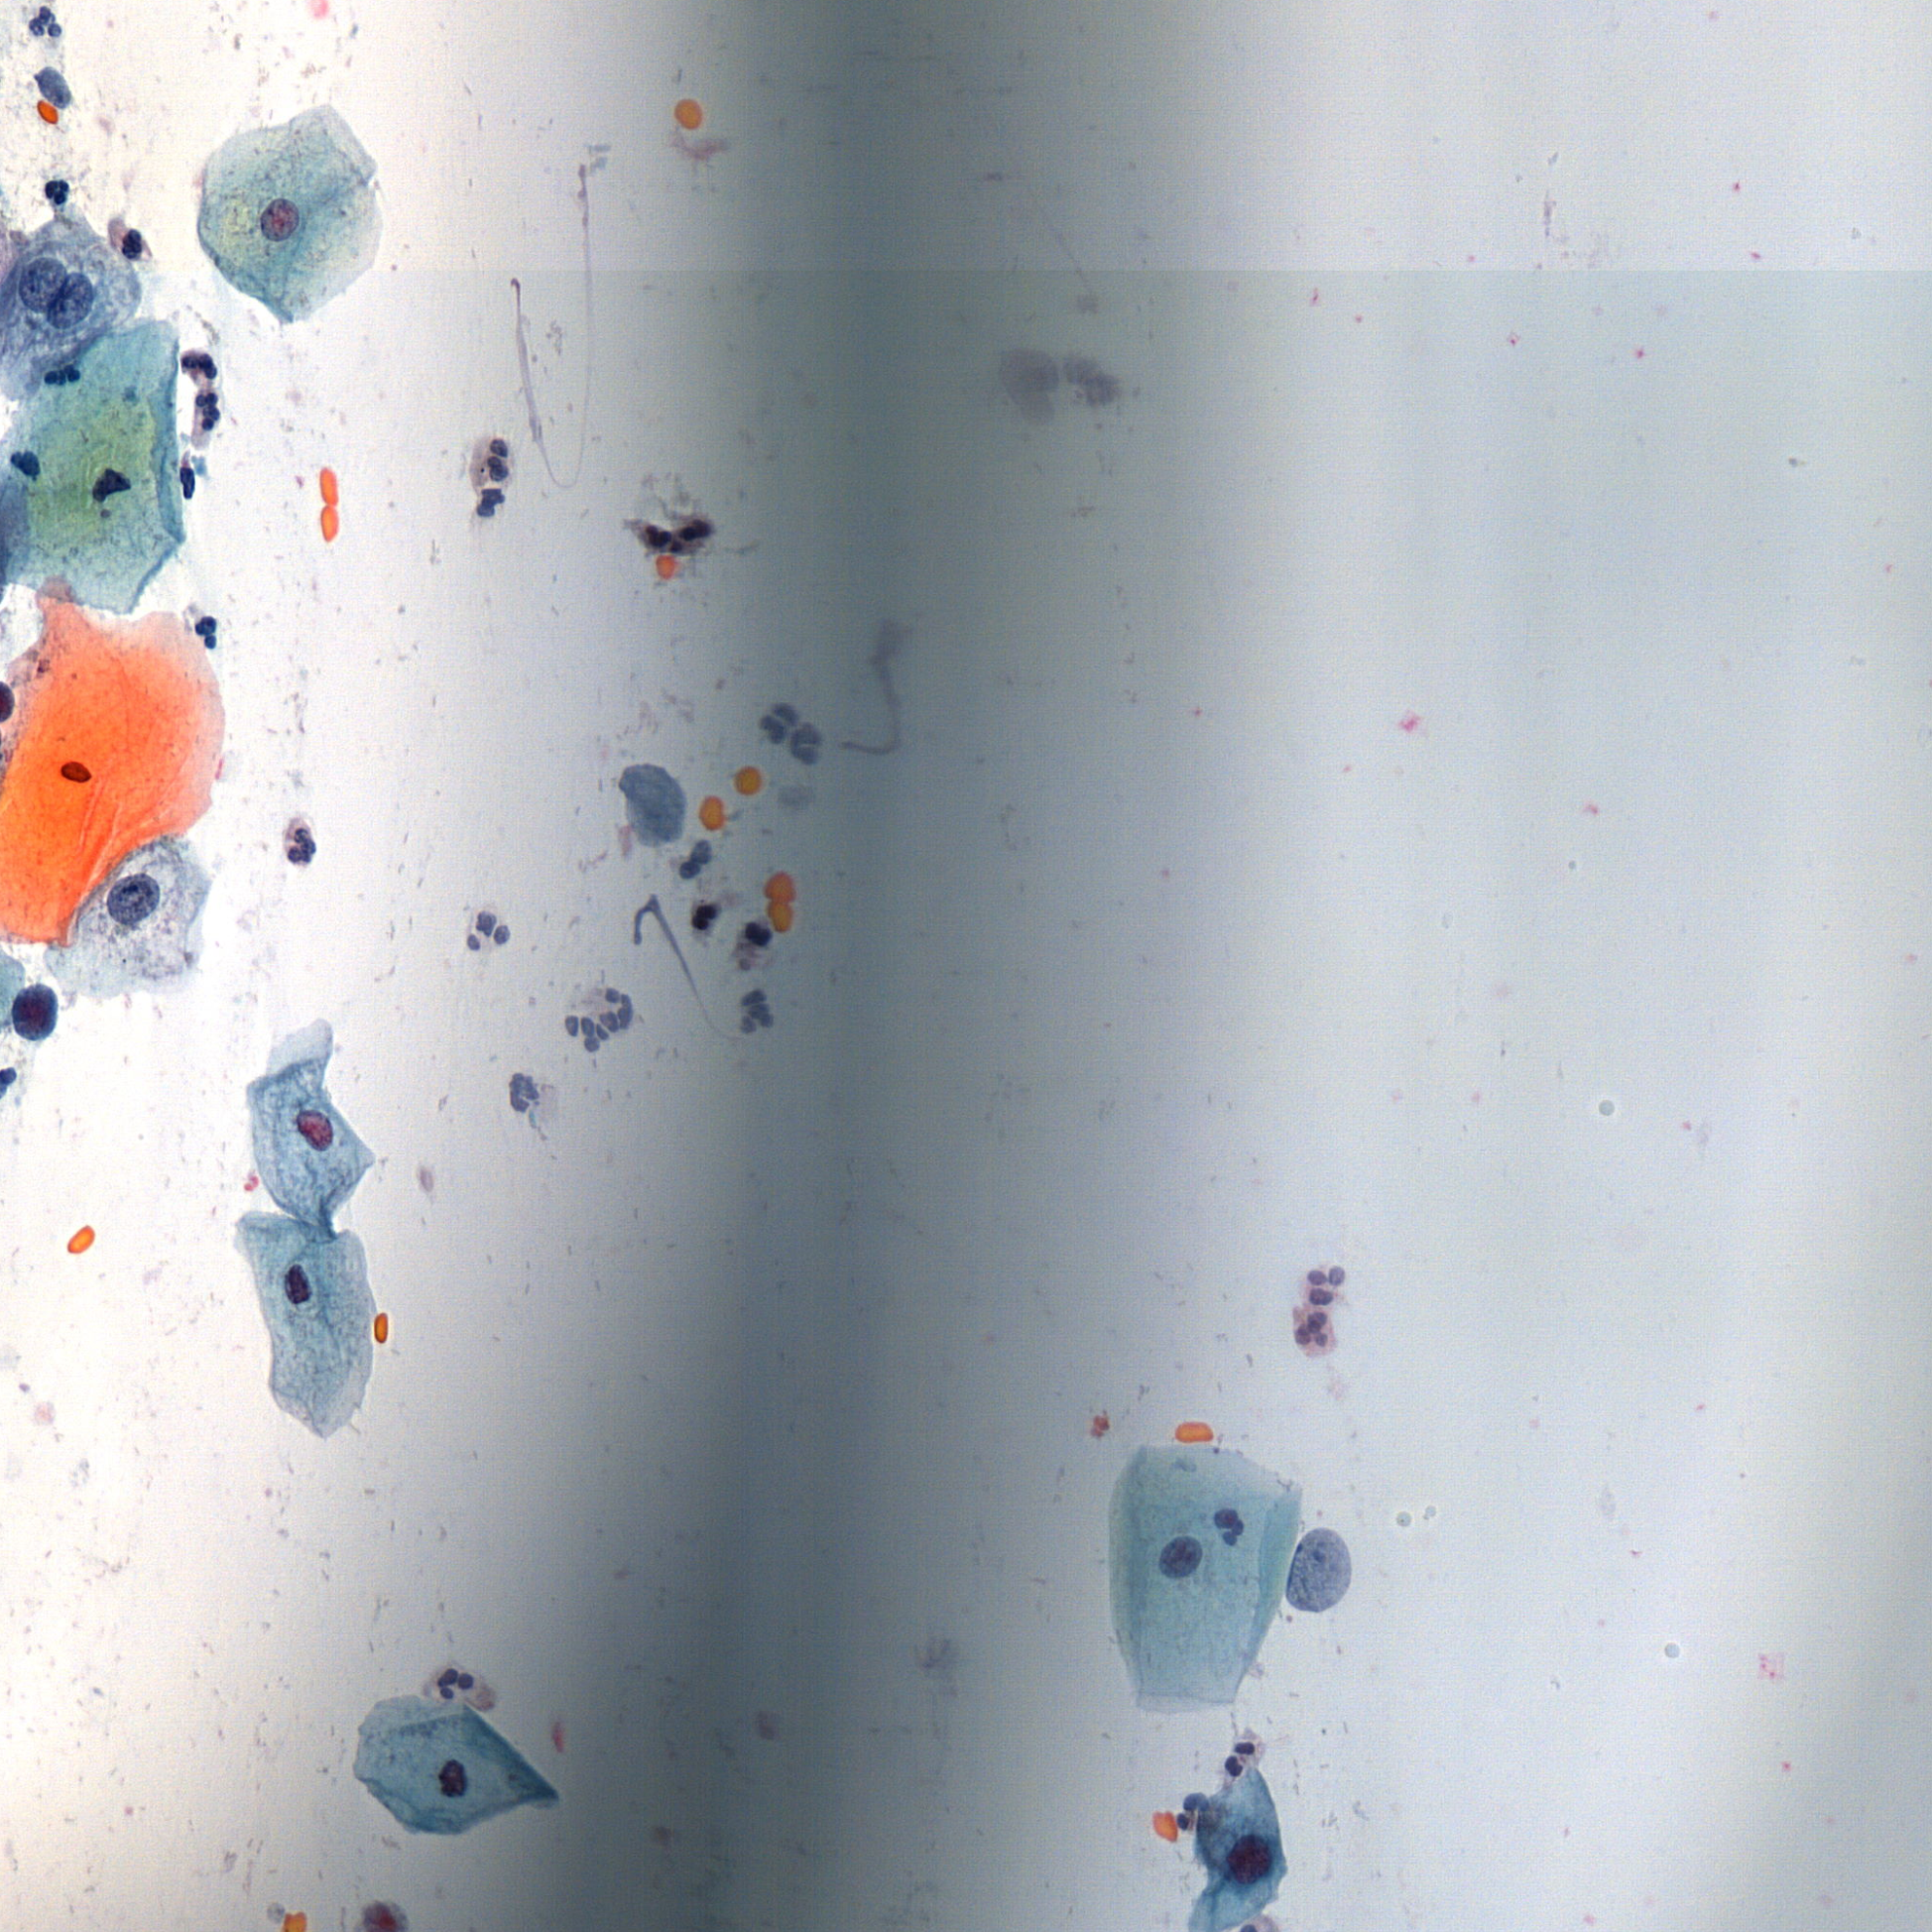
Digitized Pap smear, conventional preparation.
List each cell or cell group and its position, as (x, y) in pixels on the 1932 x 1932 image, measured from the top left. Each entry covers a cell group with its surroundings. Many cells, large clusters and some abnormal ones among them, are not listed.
Normal cells (NILM) at (281, 220)
Normal cells (NILM) at (1230, 1574)
Normal cells (NILM) at (444, 1771)
Abnormal epithelial cells at (1234, 1863)